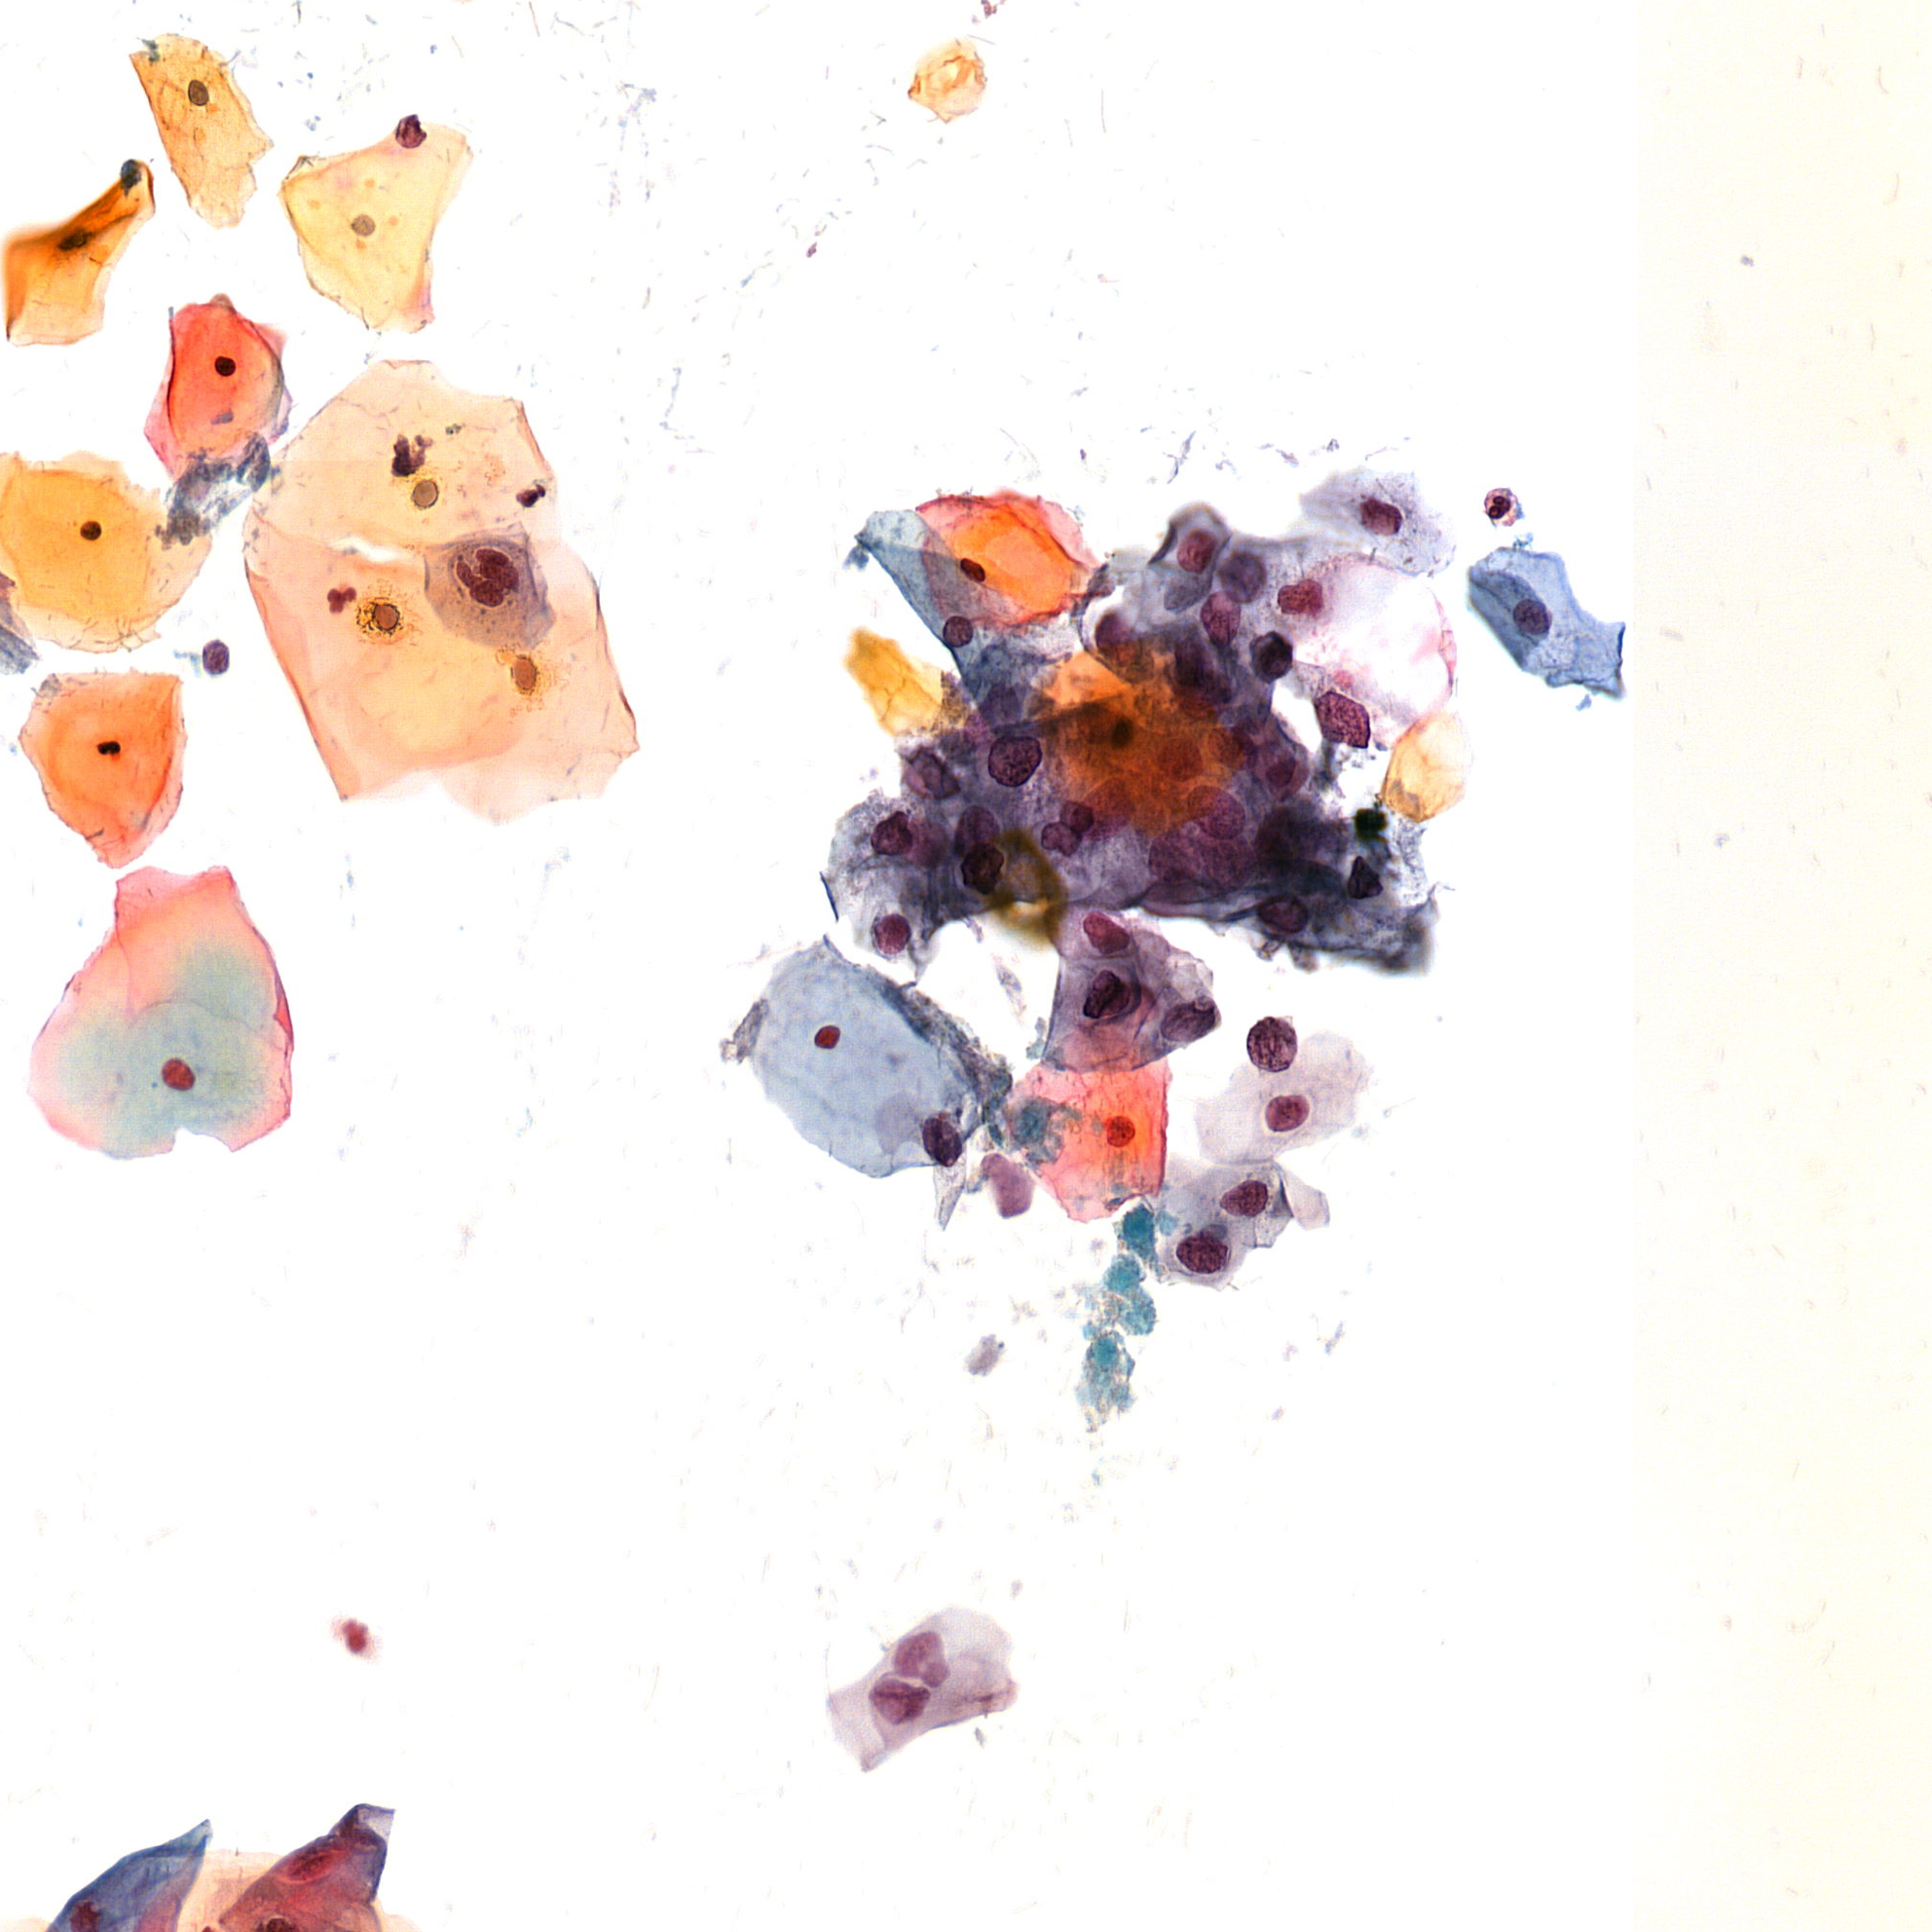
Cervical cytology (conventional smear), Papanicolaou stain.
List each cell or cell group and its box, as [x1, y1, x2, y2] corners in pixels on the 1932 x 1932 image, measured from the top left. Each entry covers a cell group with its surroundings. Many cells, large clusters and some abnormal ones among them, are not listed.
- [1269, 404, 1512, 630]: epithelial cell abnormality
- [1022, 426, 1389, 765]: epithelial cell abnormality
- [744, 690, 1057, 1022]: epithelial cell abnormality
- [960, 833, 1305, 1165]: epithelial cell abnormality
- [759, 1540, 1101, 1837]: epithelial cell abnormality